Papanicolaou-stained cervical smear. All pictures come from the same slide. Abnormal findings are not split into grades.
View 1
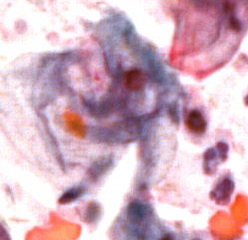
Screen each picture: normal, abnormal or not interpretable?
Not interpretable.
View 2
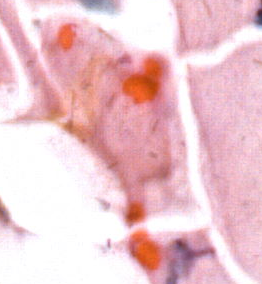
Interpretation: not interpretable.
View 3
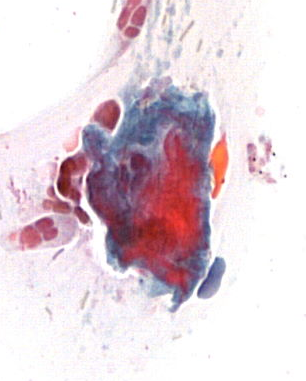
Interpretation: not interpretable.